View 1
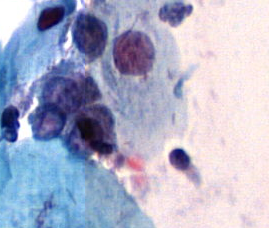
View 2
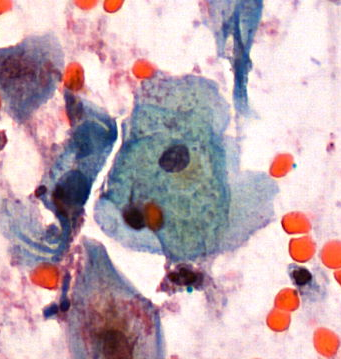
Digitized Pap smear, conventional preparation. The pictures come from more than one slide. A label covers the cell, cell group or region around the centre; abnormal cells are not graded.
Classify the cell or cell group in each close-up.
View 1: abnormal cells (epithelial cell abnormality)
View 2: negative for intraepithelial lesion or malignancy (NILM)